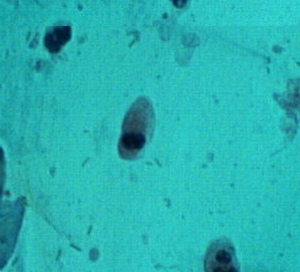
Conventional Pap smear, Papanicolaou stain, scanned with a 20x objective.
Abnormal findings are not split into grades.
Screening result: unsuitable for assessment